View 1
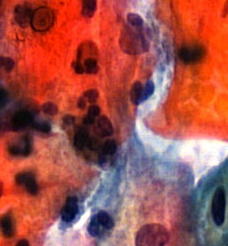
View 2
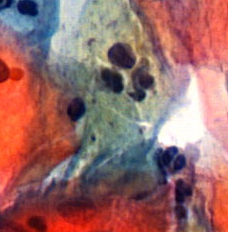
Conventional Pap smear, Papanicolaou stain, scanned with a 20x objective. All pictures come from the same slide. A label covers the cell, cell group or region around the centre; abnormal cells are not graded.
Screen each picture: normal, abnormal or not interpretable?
View 1: not interpretable
View 2: no epithelial abnormality (NILM)